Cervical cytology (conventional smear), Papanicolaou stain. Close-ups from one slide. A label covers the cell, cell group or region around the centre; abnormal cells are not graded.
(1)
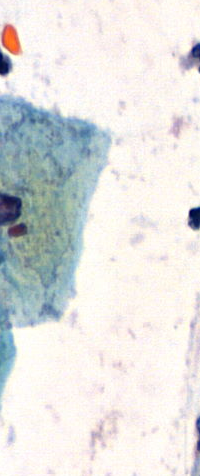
{"screening_result": "not interpretable"}
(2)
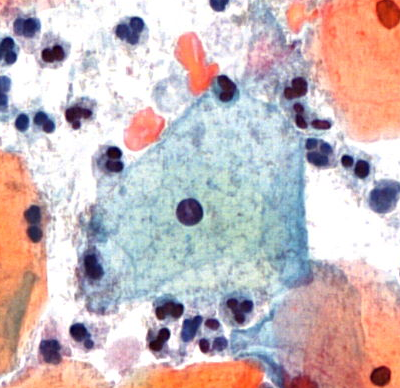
{"screening_result": "normal cells (NILM)"}
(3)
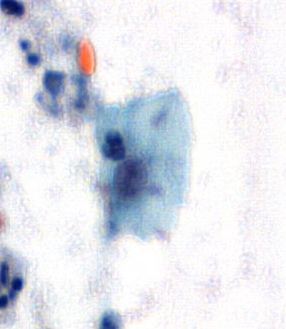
{"screening_result": "not interpretable"}